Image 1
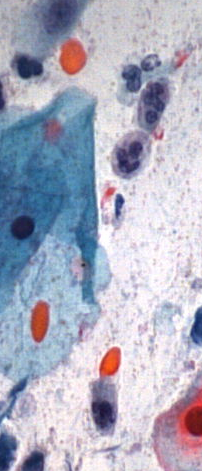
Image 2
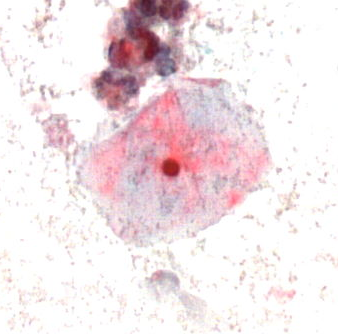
Cervical cytology (conventional smear), Papanicolaou stain.
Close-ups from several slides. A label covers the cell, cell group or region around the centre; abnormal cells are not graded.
Image 1: normal cells (NILM)
Image 2: normal cells (NILM)